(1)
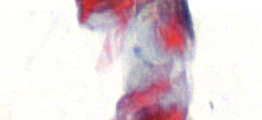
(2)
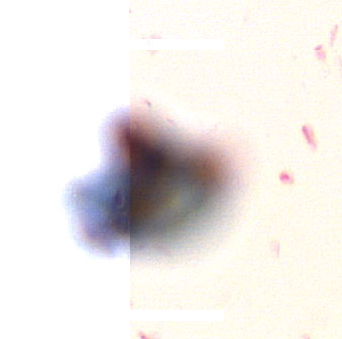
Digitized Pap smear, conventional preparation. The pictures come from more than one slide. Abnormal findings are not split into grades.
{"image_1": "not interpretable", "image_2": "not interpretable"}